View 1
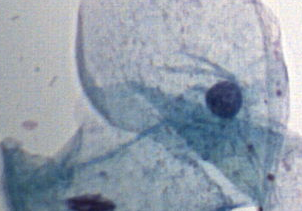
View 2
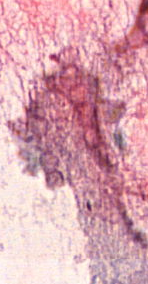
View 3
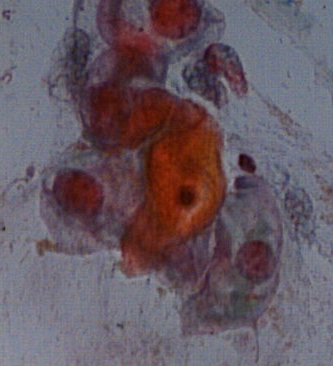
Papanicolaou-stained cervical smear.
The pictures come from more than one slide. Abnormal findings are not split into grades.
View 1: negative for intraepithelial lesion or malignancy (NILM)
View 2: unsuitable for assessment
View 3: abnormal cells (epithelial cell abnormality)